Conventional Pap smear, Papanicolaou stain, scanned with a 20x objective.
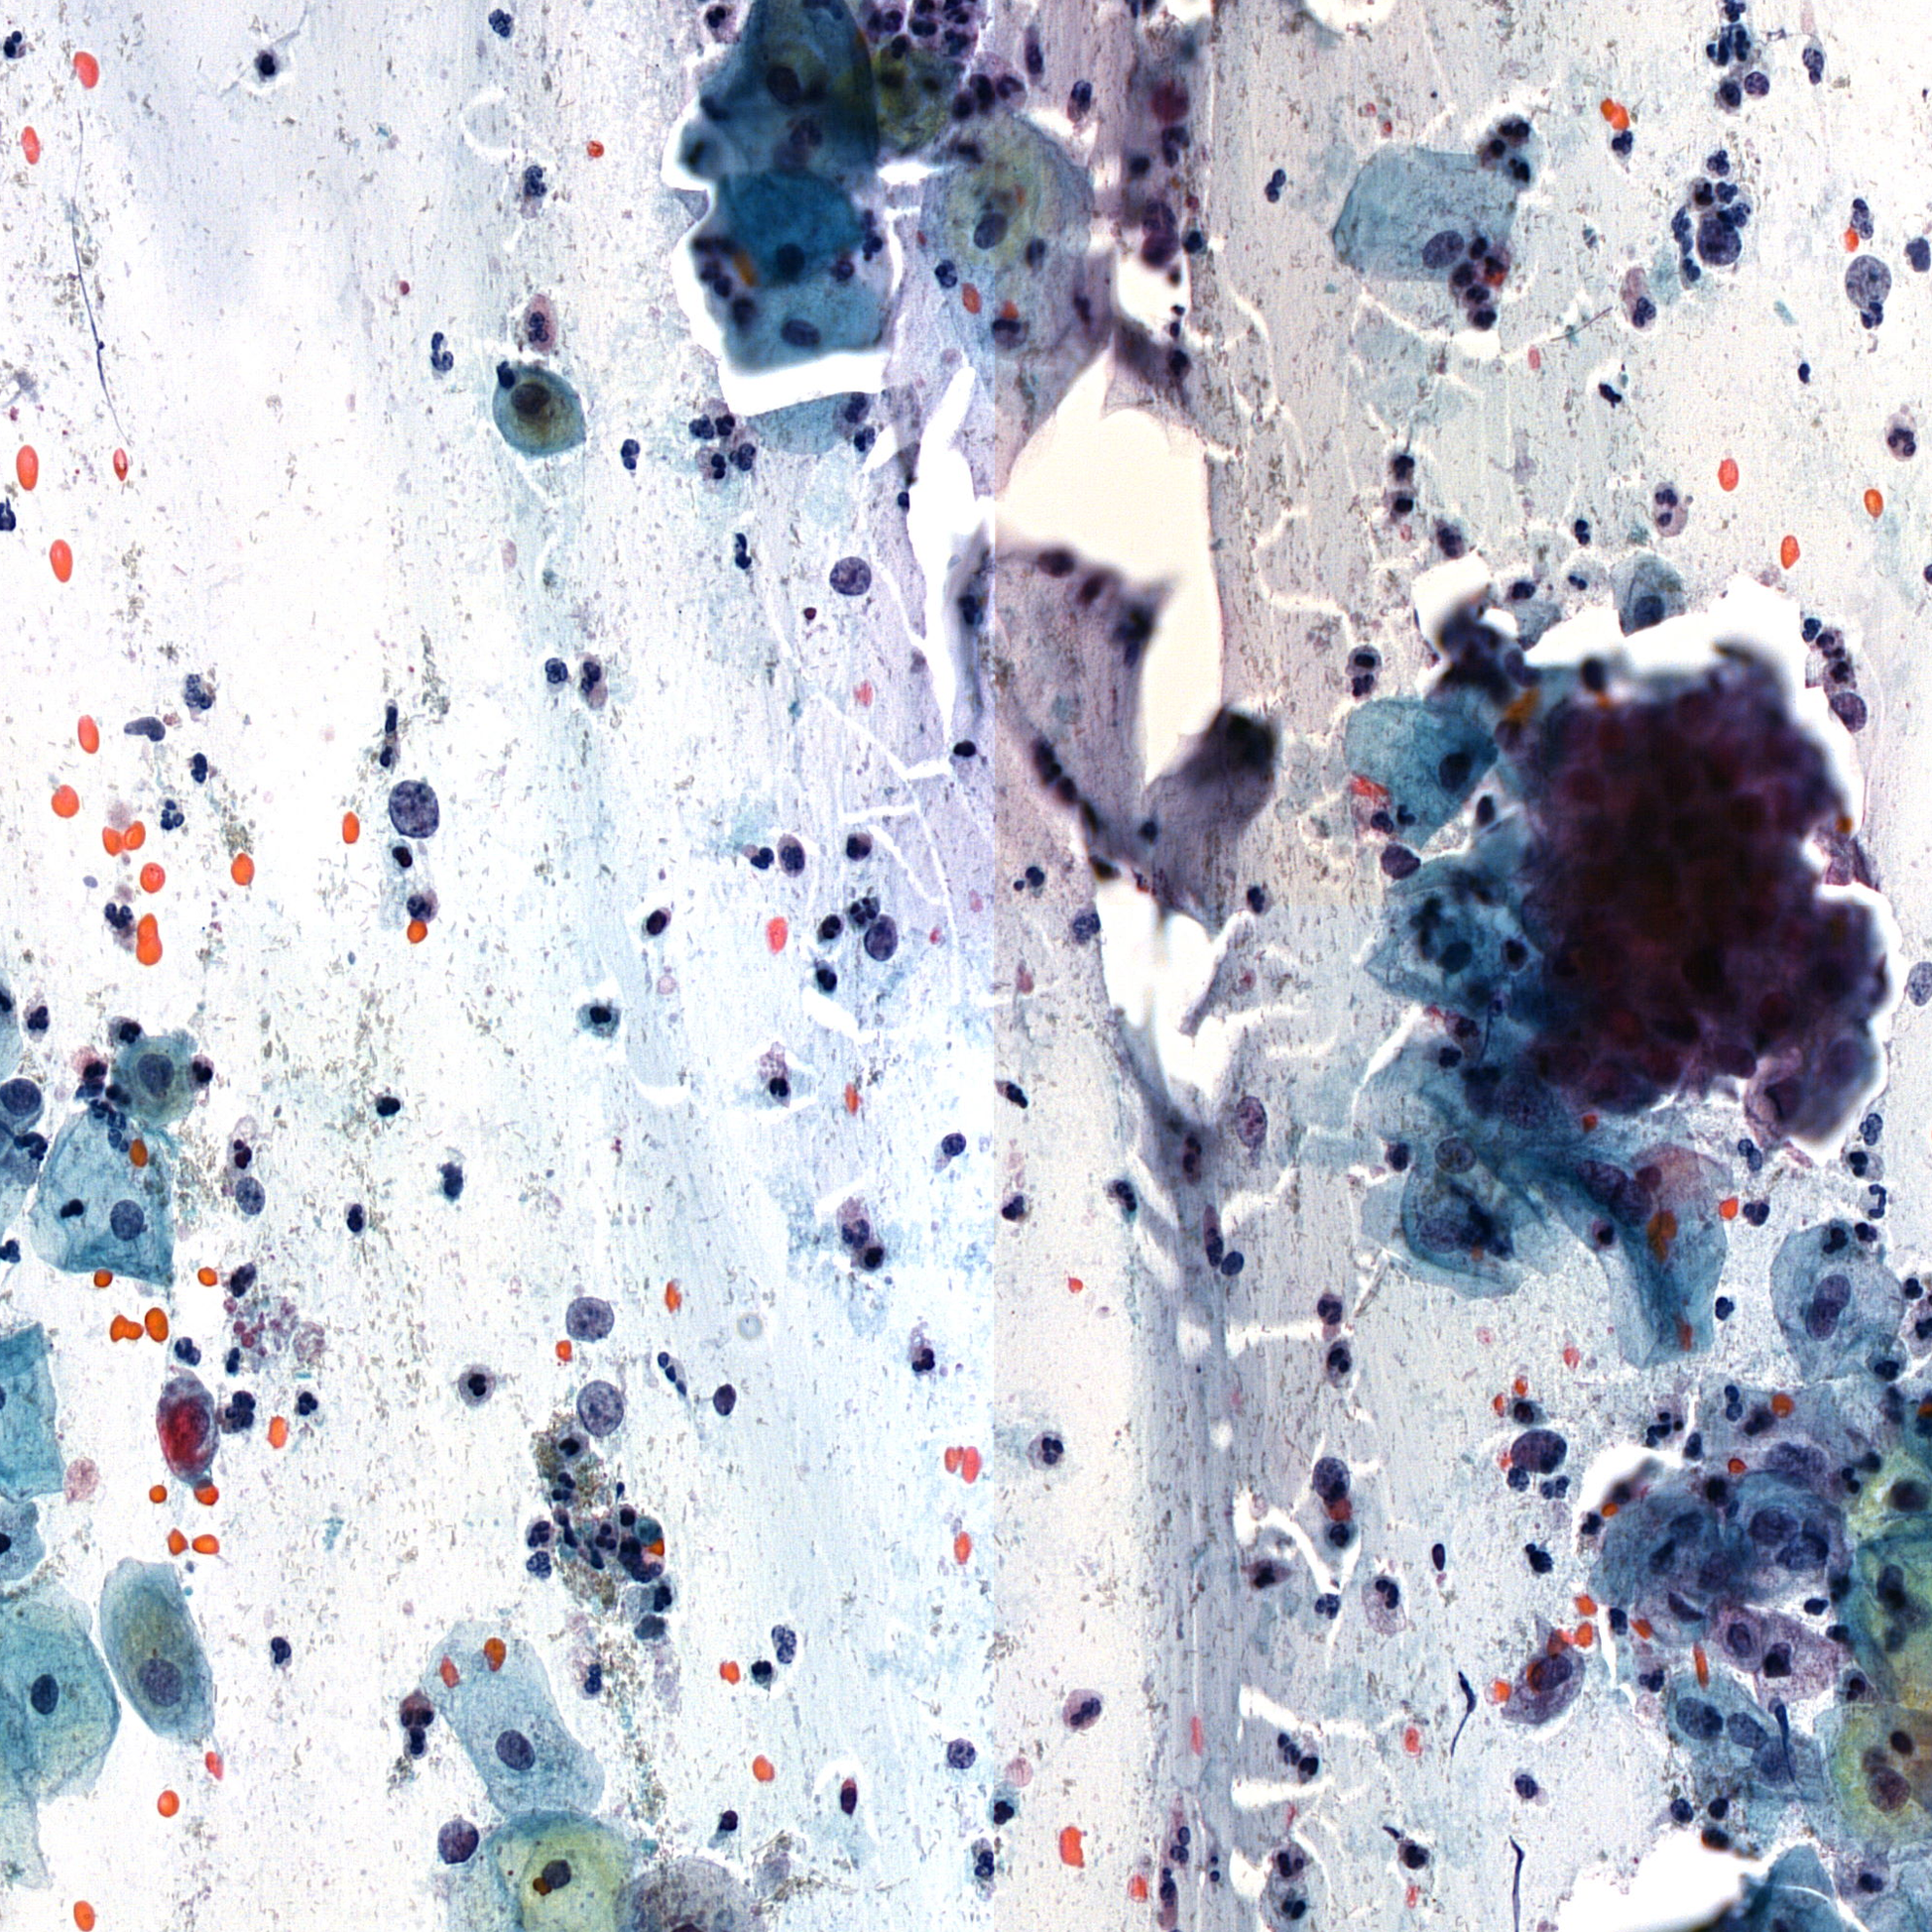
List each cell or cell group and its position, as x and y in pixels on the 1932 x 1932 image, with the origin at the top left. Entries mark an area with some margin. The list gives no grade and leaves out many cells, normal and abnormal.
Abnormal epithelial cells: x=541, y=413; x=1795, y=1036; x=1845, y=1308; x=1751, y=1755
No epithelial abnormality (NILM): x=1419, y=214; x=789, y=229; x=1011, y=268; x=522, y=1745